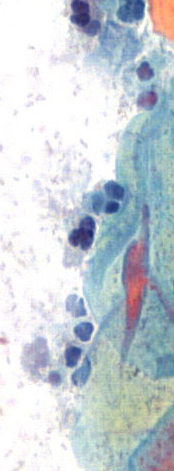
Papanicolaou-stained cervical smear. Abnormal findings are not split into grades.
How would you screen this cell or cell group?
Classified as abnormal epithelial cells.